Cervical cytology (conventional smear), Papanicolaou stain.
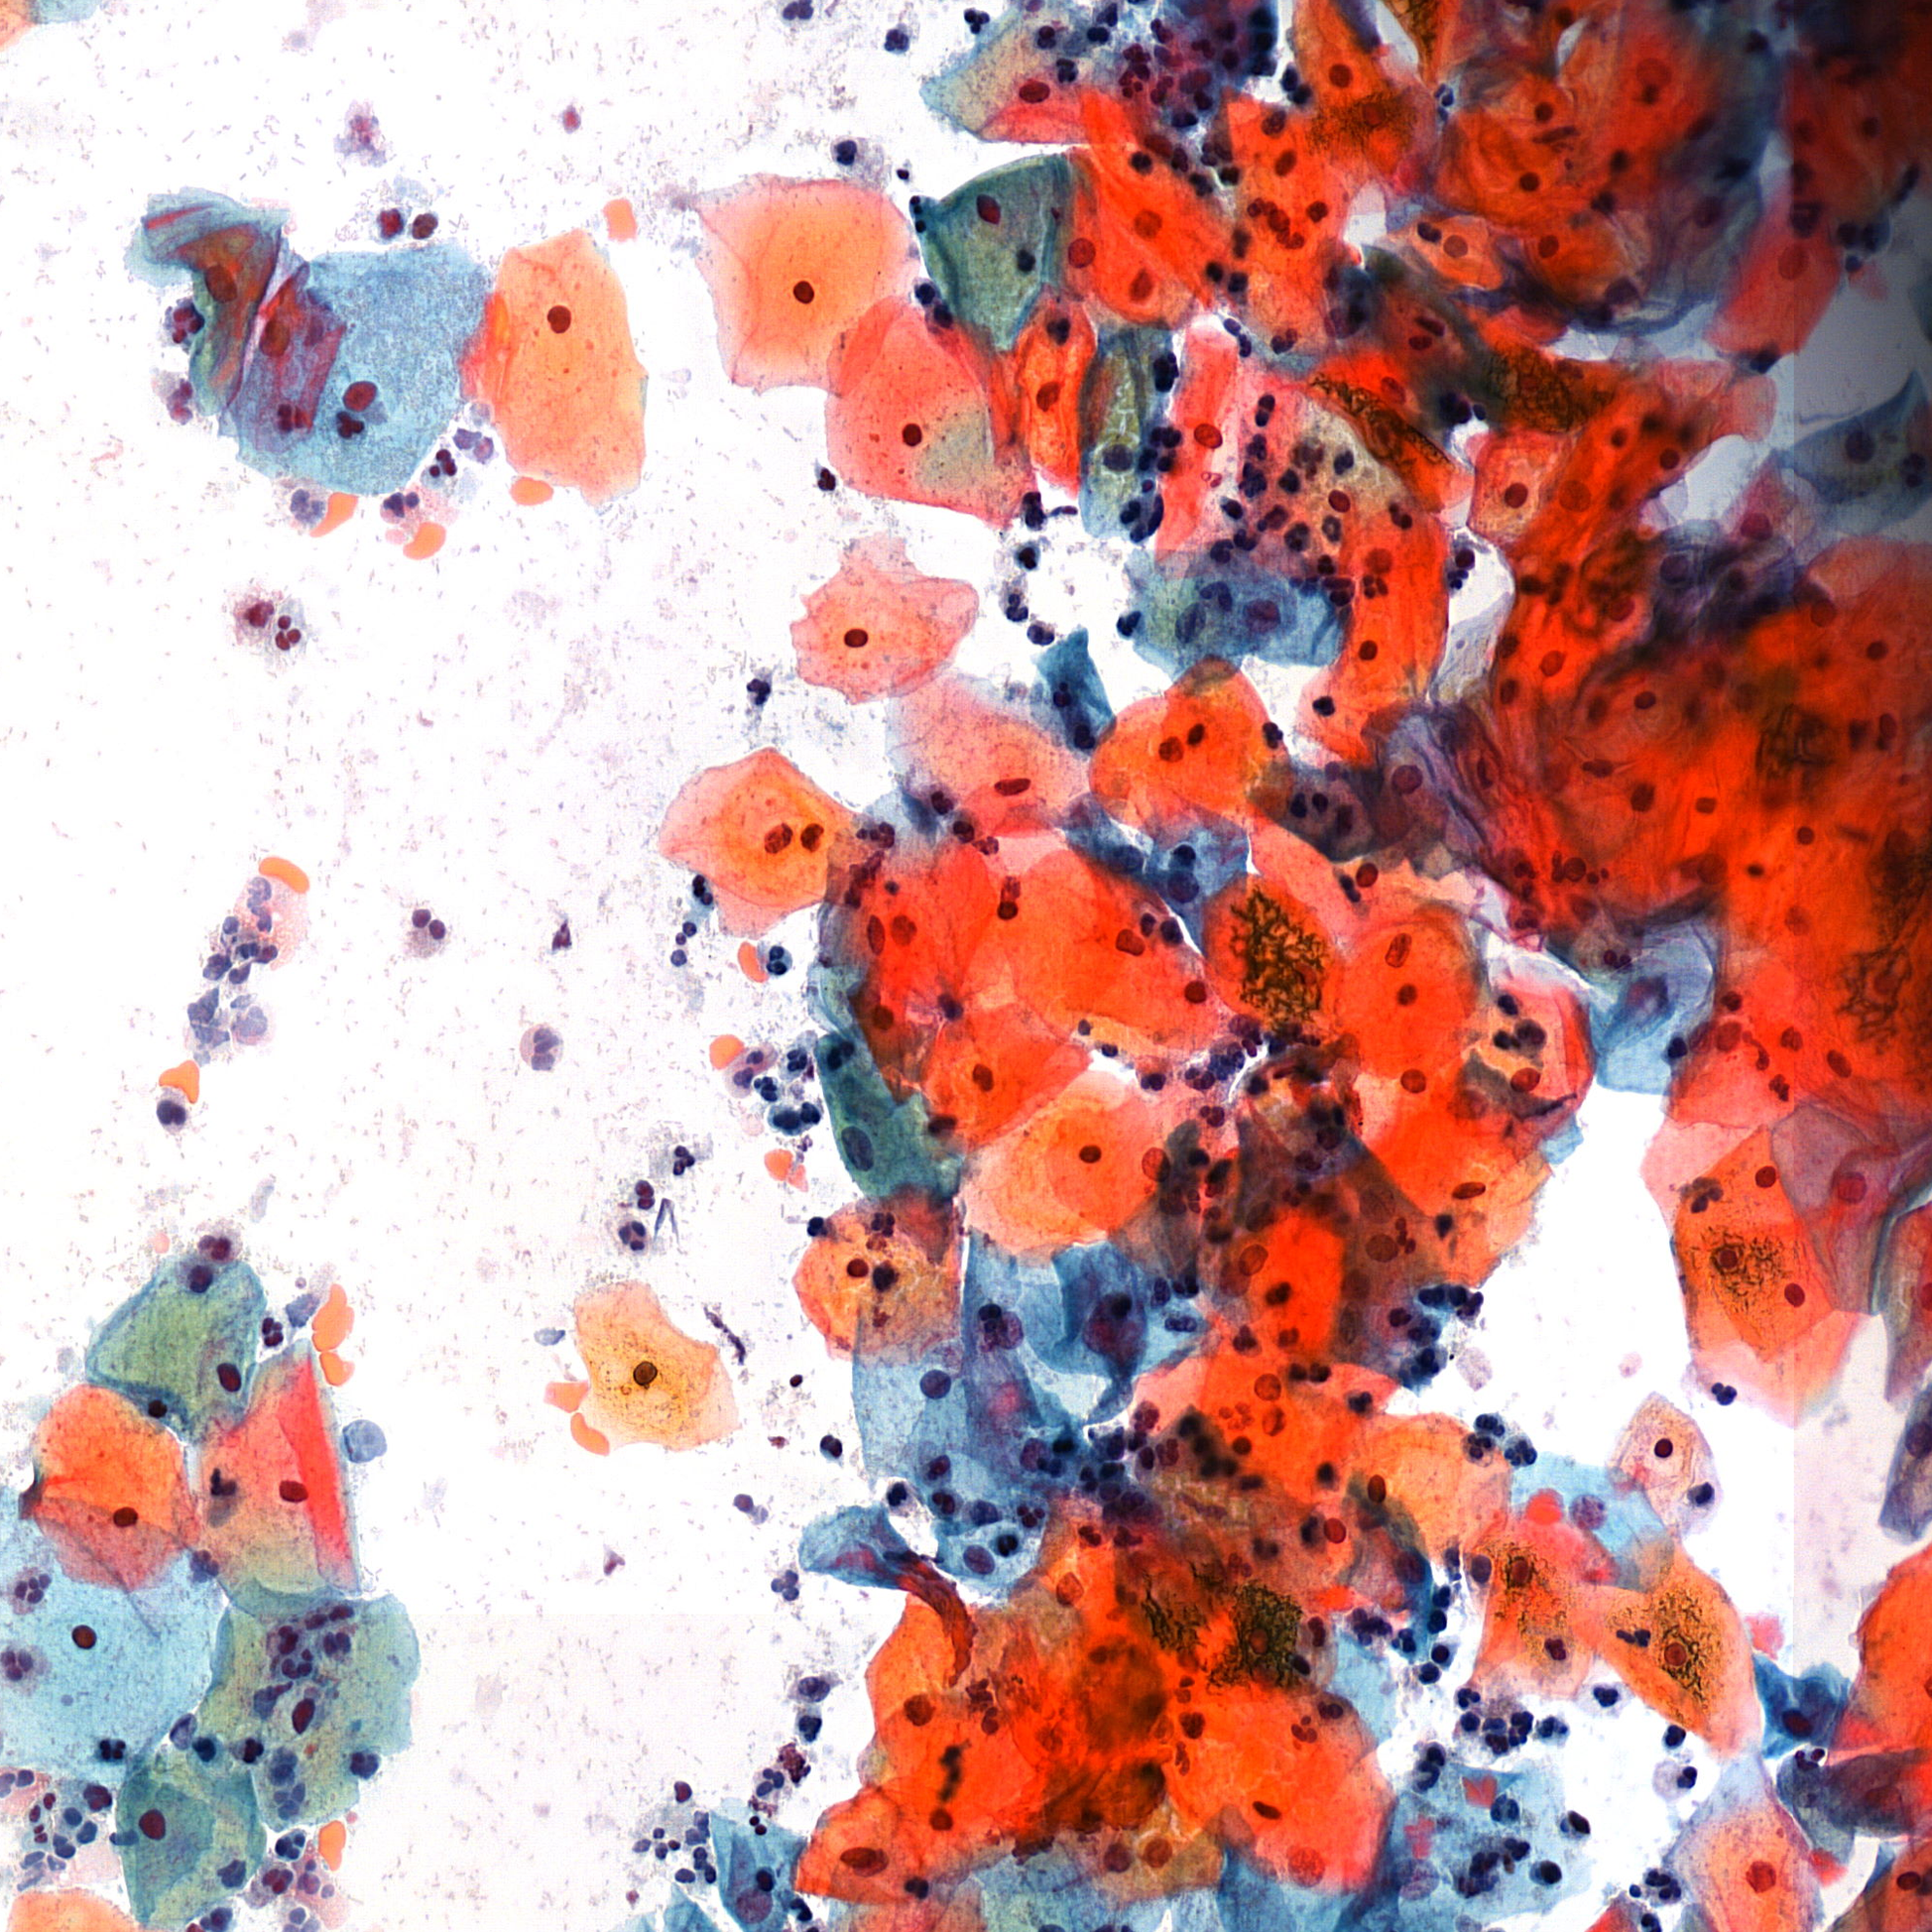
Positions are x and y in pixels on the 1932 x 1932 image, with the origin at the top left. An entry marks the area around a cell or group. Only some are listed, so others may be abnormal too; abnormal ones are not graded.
Normal cells (NILM) at x=1007, y=62
Normal cells (NILM) at x=1007, y=256
Normal cells (NILM) at x=313, y=345
Normal cells (NILM) at x=1130, y=403
Normal cells (NILM) at x=1245, y=574
Normal cells (NILM) at x=1199, y=864
Normal cells (NILM) at x=1651, y=991
Normal cells (NILM) at x=1851, y=1204
Normal cells (NILM) at x=1396, y=1319
Normal cells (NILM) at x=181, y=1340
Normal cells (NILM) at x=1616, y=1527
Normal cells (NILM) at x=841, y=1542
Normal cells (NILM) at x=118, y=1641
Normal cells (NILM) at x=271, y=1707